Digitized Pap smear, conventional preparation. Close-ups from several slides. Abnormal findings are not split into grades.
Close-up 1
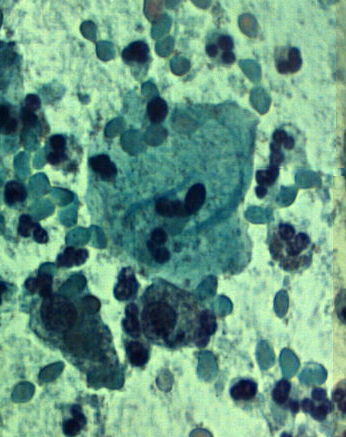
Screening result: negative for intraepithelial lesion or malignancy (NILM)
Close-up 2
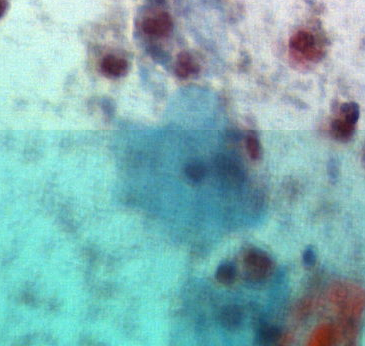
Screening result: unsuitable for assessment
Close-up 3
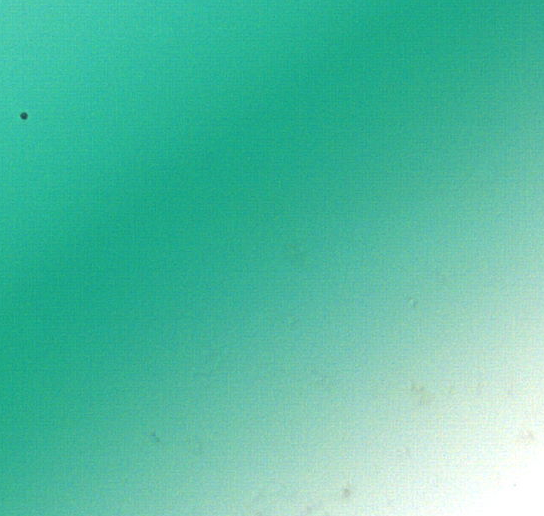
Screening result: unsuitable for assessment
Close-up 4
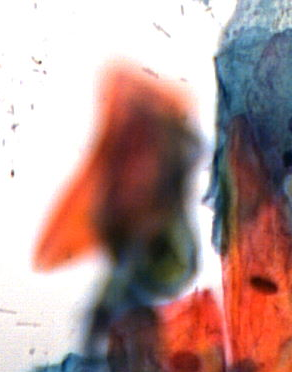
Screening result: unsuitable for assessment
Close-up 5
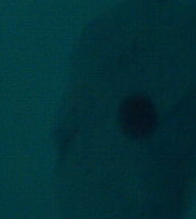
Screening result: unsuitable for assessment
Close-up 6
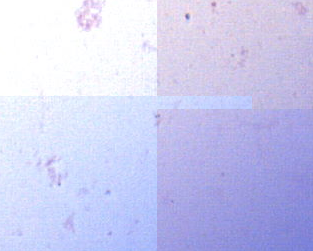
Screening result: unsuitable for assessment
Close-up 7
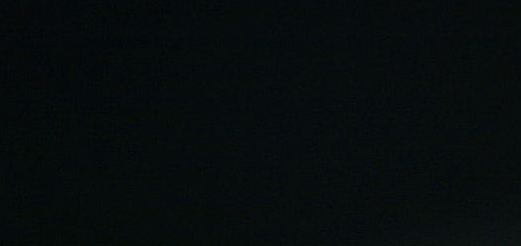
Screening result: unsuitable for assessment
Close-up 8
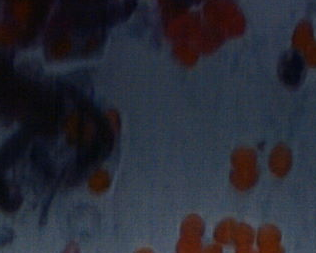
Screening result: unsuitable for assessment